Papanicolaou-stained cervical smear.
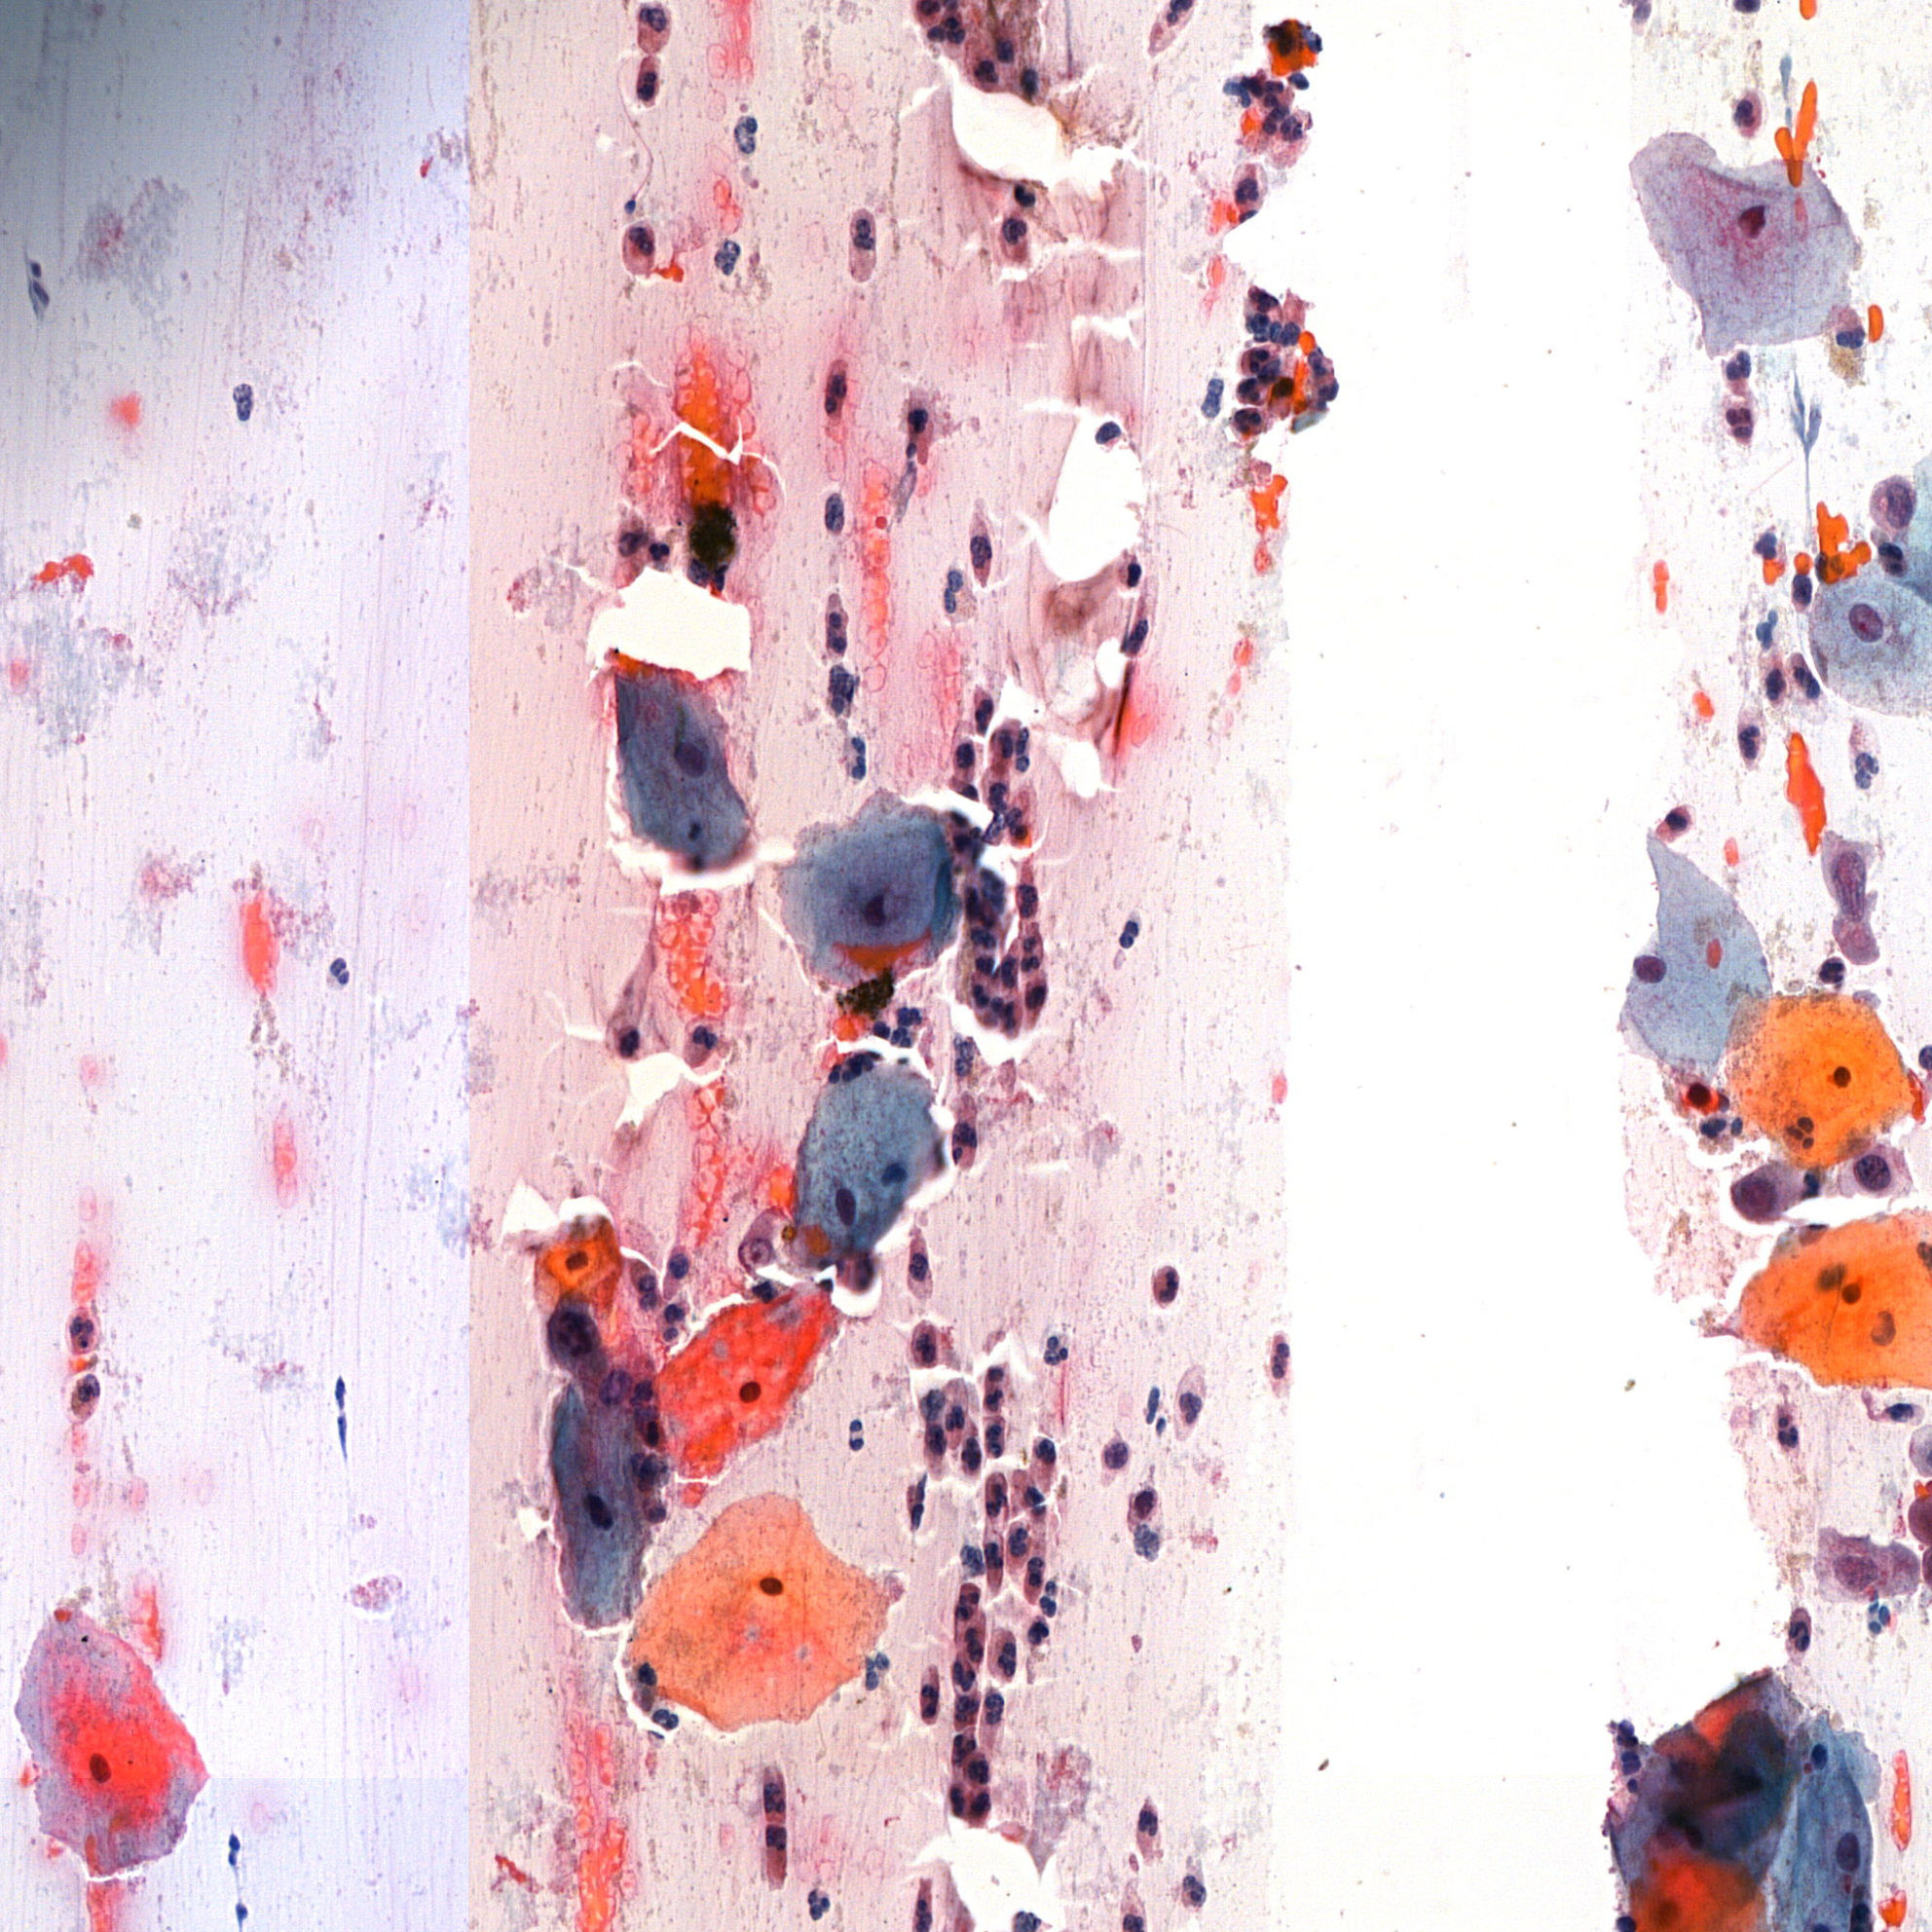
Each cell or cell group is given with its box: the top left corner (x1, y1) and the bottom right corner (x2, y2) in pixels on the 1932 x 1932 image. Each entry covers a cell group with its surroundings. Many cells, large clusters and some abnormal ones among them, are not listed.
- x1=698, y1=711, x2=1060, y2=1036: normal, NILM
- x1=479, y1=1208, x2=929, y2=1552: normal, NILM
- x1=1818, y1=1469, x2=1931, y2=1682: epithelial cell abnormality